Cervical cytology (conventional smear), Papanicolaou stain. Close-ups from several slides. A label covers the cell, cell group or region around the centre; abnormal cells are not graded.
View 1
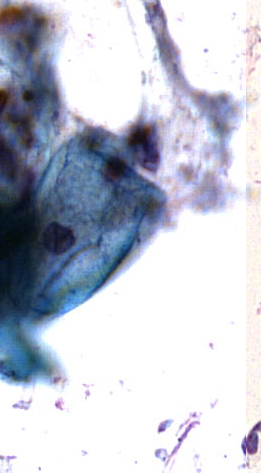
Not interpretable.
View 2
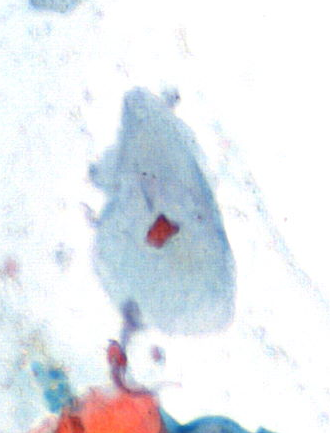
Read as normal, NILM.
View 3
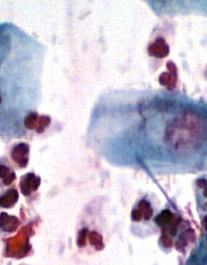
Not interpretable.
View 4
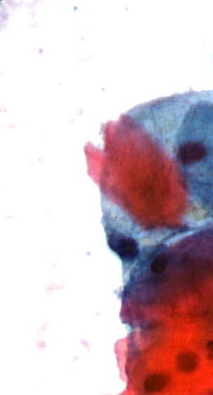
Interpretation: not interpretable.